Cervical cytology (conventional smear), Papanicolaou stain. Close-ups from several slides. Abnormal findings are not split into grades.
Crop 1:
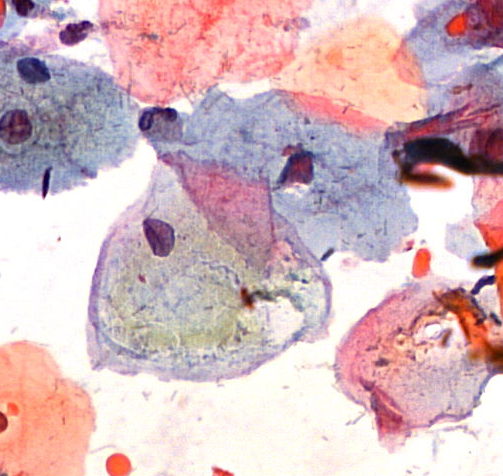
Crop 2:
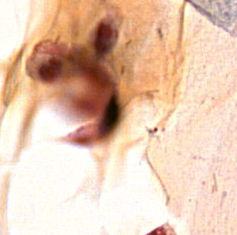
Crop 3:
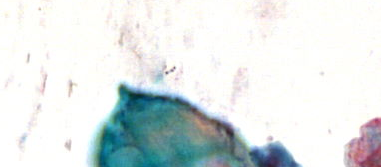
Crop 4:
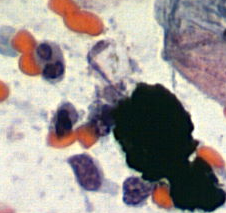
{"crop_1": "normal cells (NILM)", "crop_2": "not interpretable", "crop_3": "not interpretable", "crop_4": "not interpretable"}